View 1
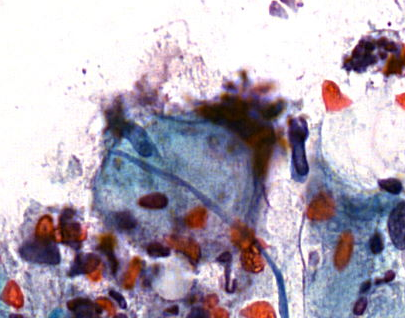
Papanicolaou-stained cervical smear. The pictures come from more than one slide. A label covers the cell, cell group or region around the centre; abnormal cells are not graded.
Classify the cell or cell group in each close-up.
Classified as normal, NILM.
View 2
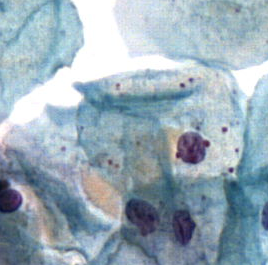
Read as normal, NILM.
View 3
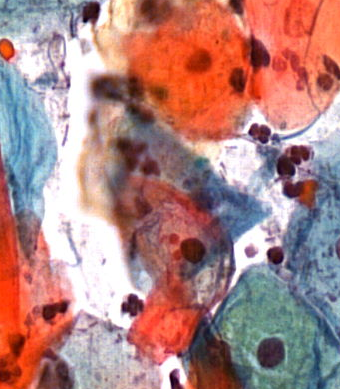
Interpretation: normal, NILM.
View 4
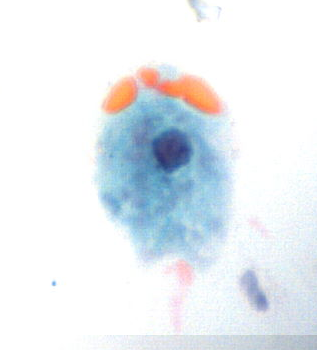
Read as normal, NILM.
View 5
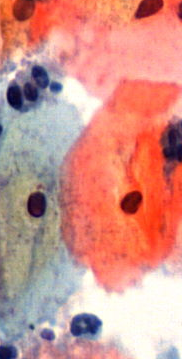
Normal, NILM.